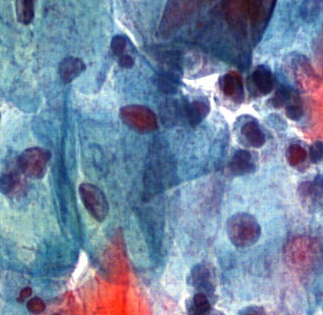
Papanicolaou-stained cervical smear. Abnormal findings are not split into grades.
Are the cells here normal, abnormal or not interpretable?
Normal, NILM.